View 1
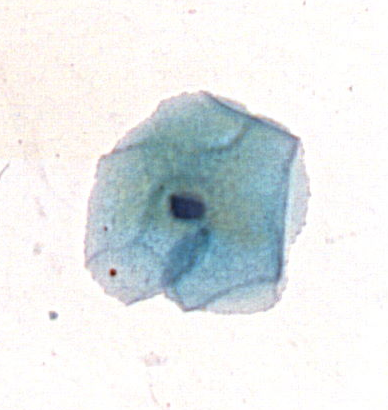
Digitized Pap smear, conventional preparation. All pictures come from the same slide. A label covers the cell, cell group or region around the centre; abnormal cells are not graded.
Negative for intraepithelial lesion or malignancy (NILM).
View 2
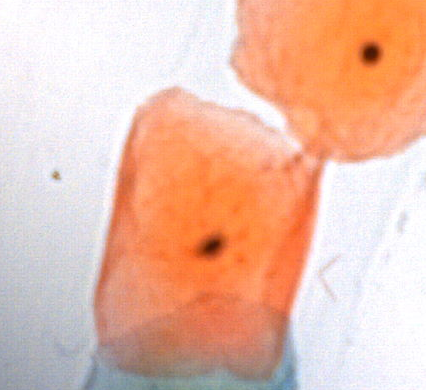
Classified as negative for intraepithelial lesion or malignancy (NILM).
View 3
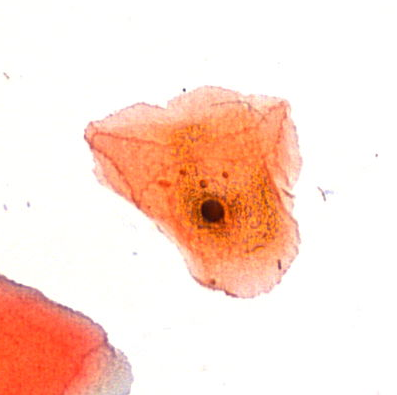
Negative for intraepithelial lesion or malignancy (NILM).
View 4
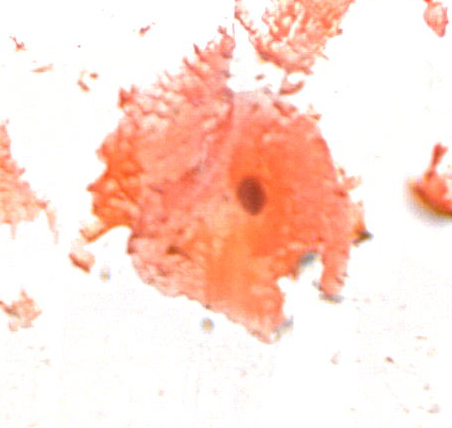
Classified as negative for intraepithelial lesion or malignancy (NILM).
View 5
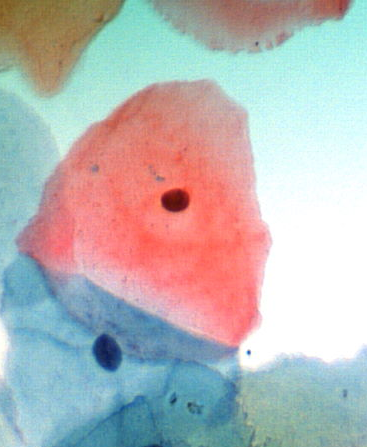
Classified as negative for intraepithelial lesion or malignancy (NILM).
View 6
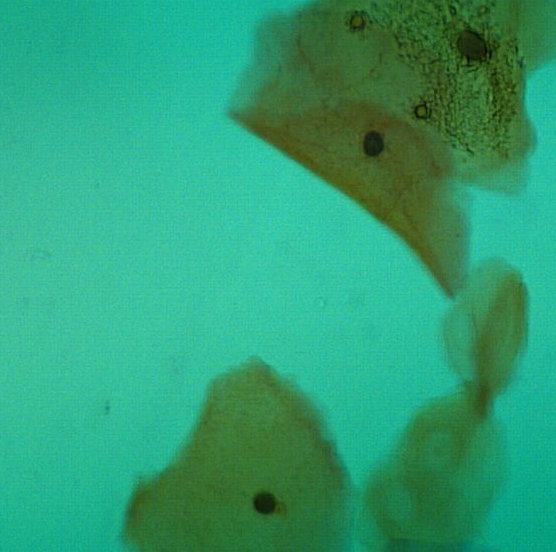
Classified as negative for intraepithelial lesion or malignancy (NILM).
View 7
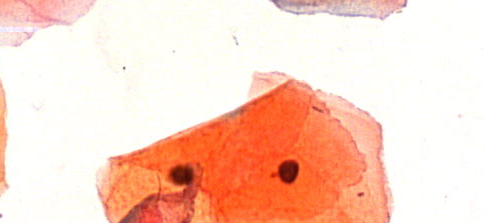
Read as negative for intraepithelial lesion or malignancy (NILM).
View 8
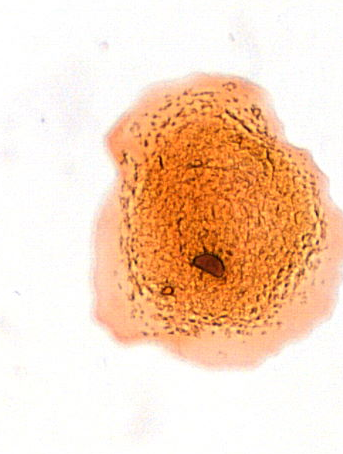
Classified as negative for intraepithelial lesion or malignancy (NILM).